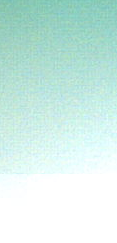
Cervical cytology (conventional smear), Papanicolaou stain.
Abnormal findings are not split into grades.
Classified as not suitable for evaluation.